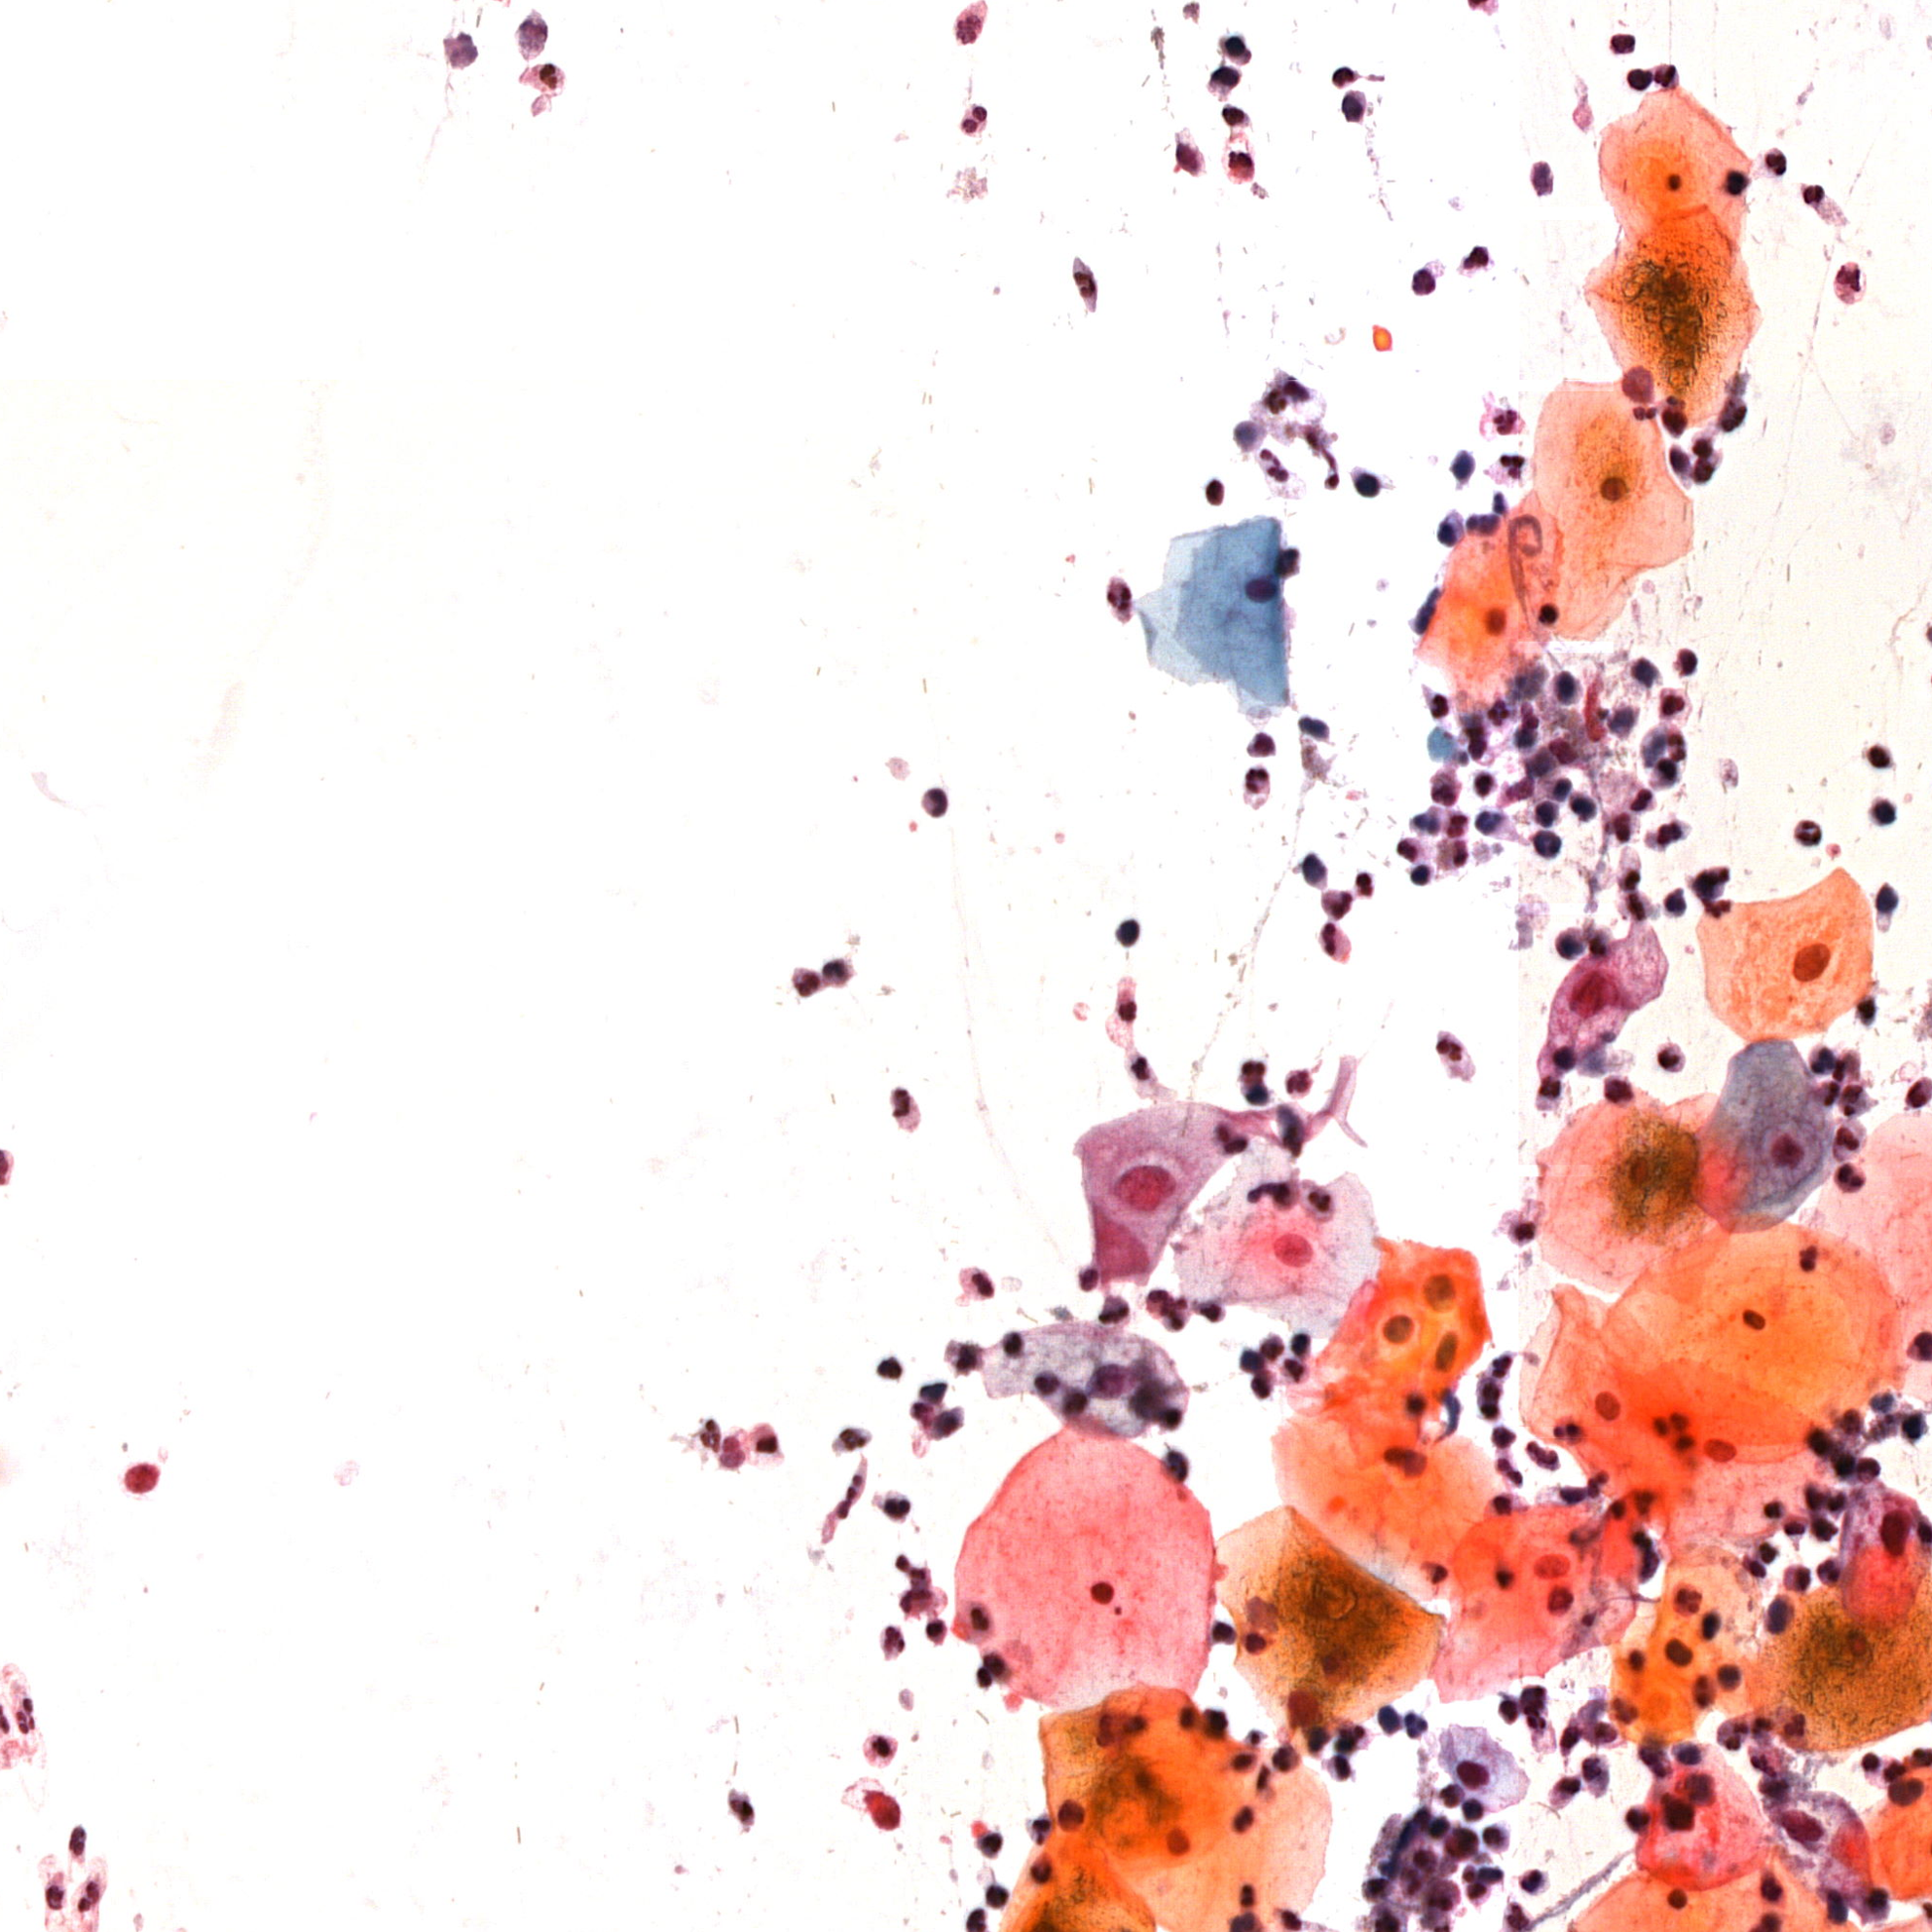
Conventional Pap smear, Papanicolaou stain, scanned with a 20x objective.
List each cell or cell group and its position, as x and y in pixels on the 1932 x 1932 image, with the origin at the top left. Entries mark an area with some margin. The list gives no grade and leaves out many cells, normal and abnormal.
Abnormal cells (epithelial cell abnormality): x=1783, y=961; x=1635, y=968
Normal cells (NILM): x=1222, y=611; x=1499, y=613; x=1656, y=1187